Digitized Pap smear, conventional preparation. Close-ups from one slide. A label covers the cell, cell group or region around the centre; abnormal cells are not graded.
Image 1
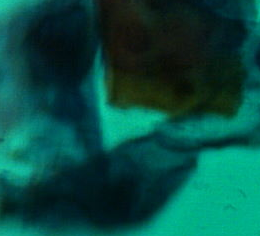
Seen here: not suitable for evaluation.
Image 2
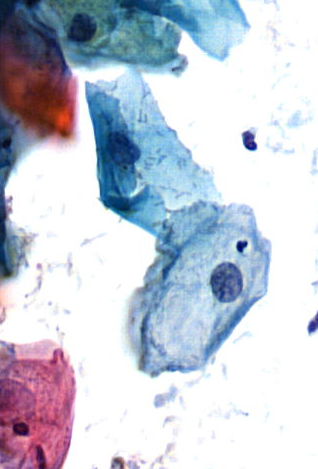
Interpretation: normal, NILM.
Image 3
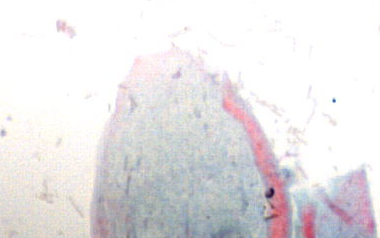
Read as not suitable for evaluation.
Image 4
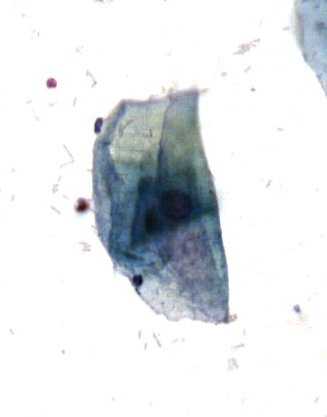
Interpretation: not suitable for evaluation.